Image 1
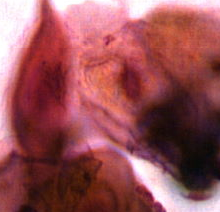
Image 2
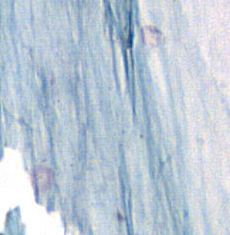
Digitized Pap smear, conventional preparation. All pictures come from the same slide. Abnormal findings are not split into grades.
Image 1: not suitable for evaluation
Image 2: not suitable for evaluation